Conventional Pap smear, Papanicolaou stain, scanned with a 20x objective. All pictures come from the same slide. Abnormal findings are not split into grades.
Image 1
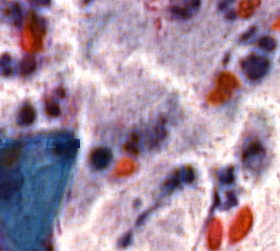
Screening result: not suitable for evaluation
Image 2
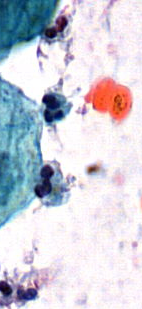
Screening result: not suitable for evaluation
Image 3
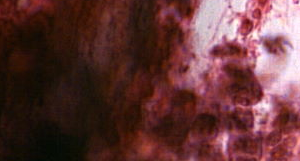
Screening result: not suitable for evaluation
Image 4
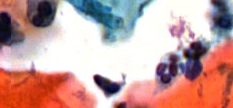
Screening result: not suitable for evaluation
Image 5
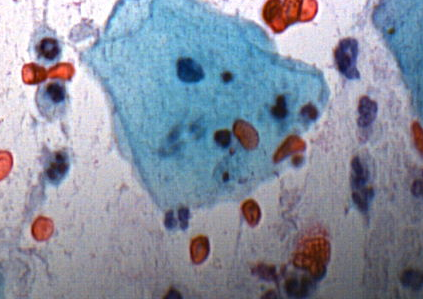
Screening result: no epithelial abnormality (NILM)
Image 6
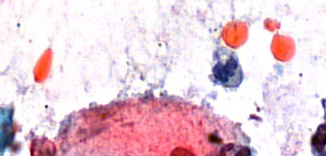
Screening result: not suitable for evaluation
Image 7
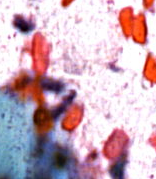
Screening result: not suitable for evaluation
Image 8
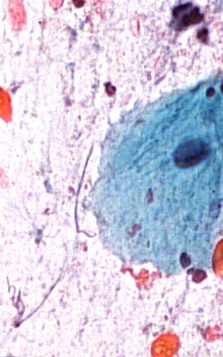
Screening result: not suitable for evaluation